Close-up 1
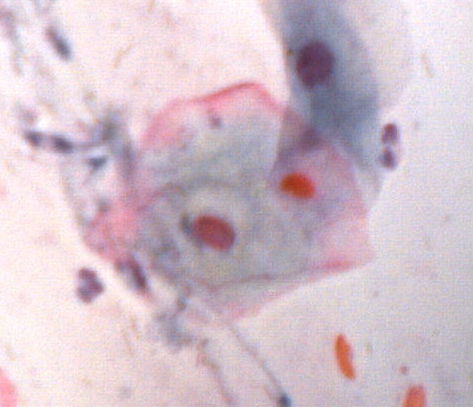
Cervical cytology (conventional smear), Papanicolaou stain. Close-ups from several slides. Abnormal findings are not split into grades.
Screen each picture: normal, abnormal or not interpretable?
Classified as unsuitable for assessment.
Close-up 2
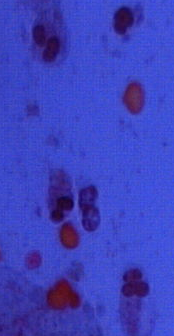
Interpretation: unsuitable for assessment.
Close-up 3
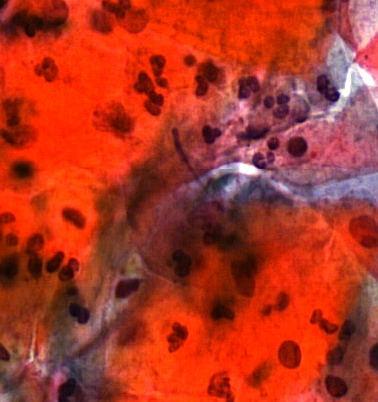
Unsuitable for assessment.
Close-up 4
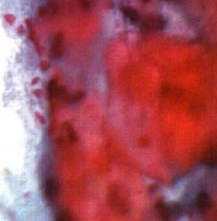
Unsuitable for assessment.
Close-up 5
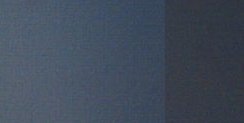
Seen here: unsuitable for assessment.